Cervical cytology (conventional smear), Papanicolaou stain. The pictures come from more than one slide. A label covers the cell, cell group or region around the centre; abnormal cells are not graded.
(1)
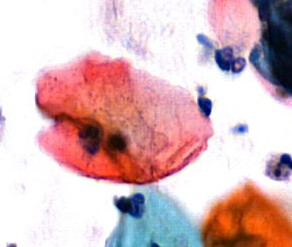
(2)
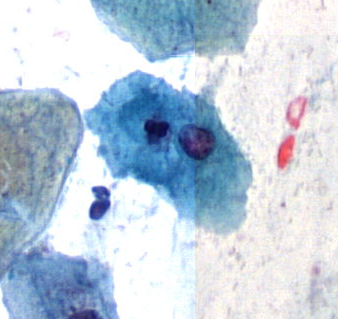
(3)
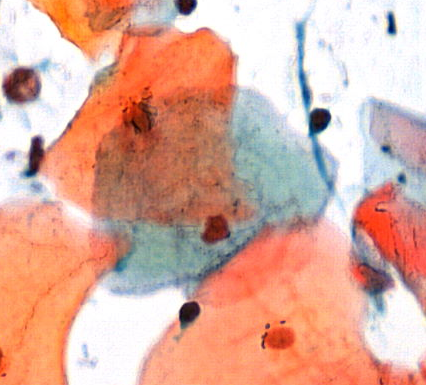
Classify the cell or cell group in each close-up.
Image 1: normal, NILM
Image 2: abnormal cells (epithelial cell abnormality)
Image 3: normal, NILM